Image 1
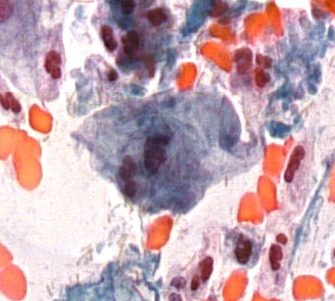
Cervical cytology (conventional smear), Papanicolaou stain.
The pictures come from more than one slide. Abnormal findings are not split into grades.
Normal cells (NILM).
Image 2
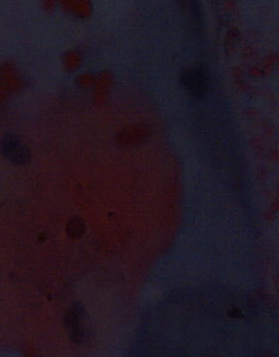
Not suitable for evaluation.